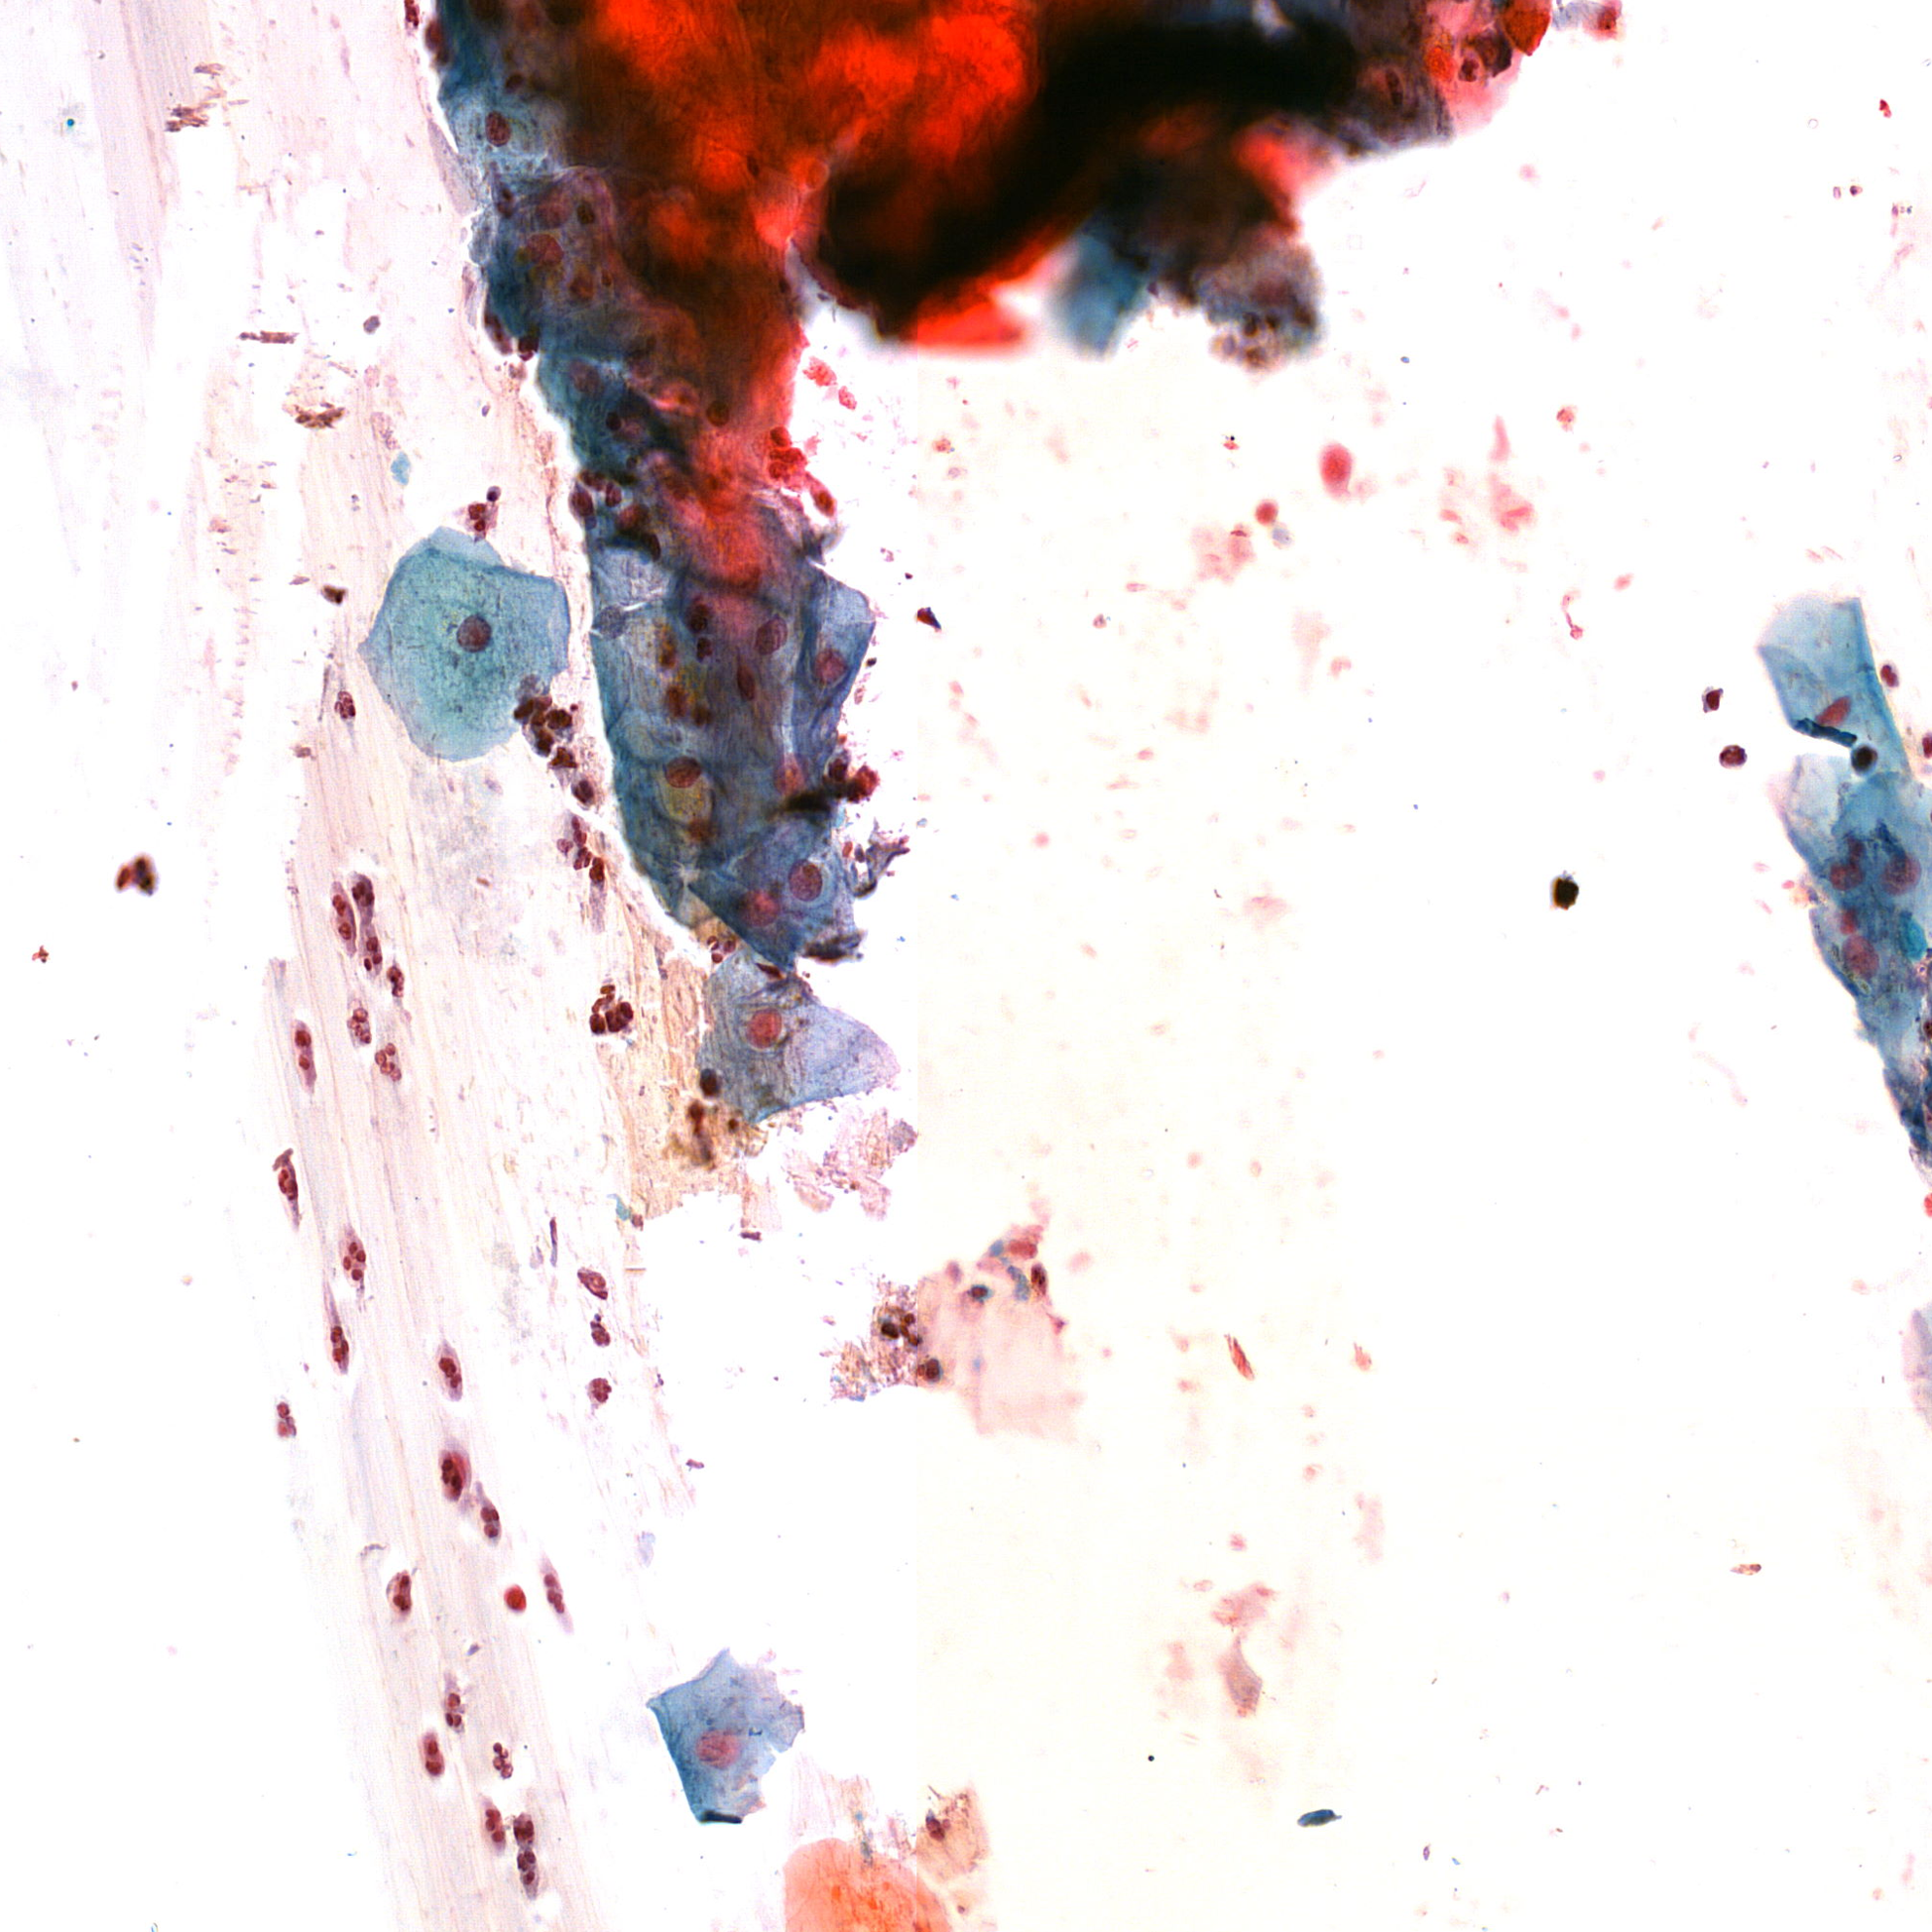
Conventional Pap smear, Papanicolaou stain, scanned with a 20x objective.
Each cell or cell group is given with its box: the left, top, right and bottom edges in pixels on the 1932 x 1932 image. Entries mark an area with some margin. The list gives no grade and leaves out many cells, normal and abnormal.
- left=1683, top=508, right=1932, bottom=832: normal cells (NILM)
- left=1710, top=686, right=1932, bottom=1156: epithelial cell abnormality